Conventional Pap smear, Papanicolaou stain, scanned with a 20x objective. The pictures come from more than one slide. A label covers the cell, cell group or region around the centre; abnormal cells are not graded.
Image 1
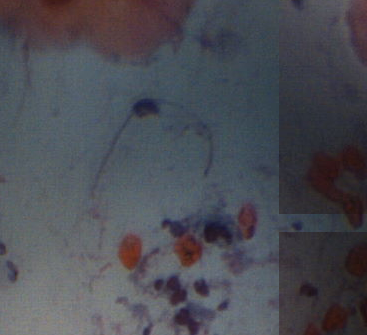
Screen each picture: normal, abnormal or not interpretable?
Classified as not interpretable.
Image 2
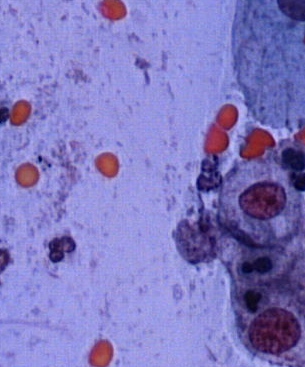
Seen here: abnormal epithelial cells.
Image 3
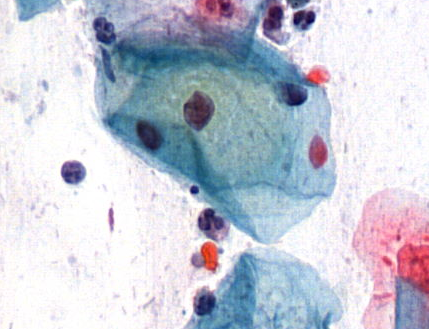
Seen here: normal, NILM.